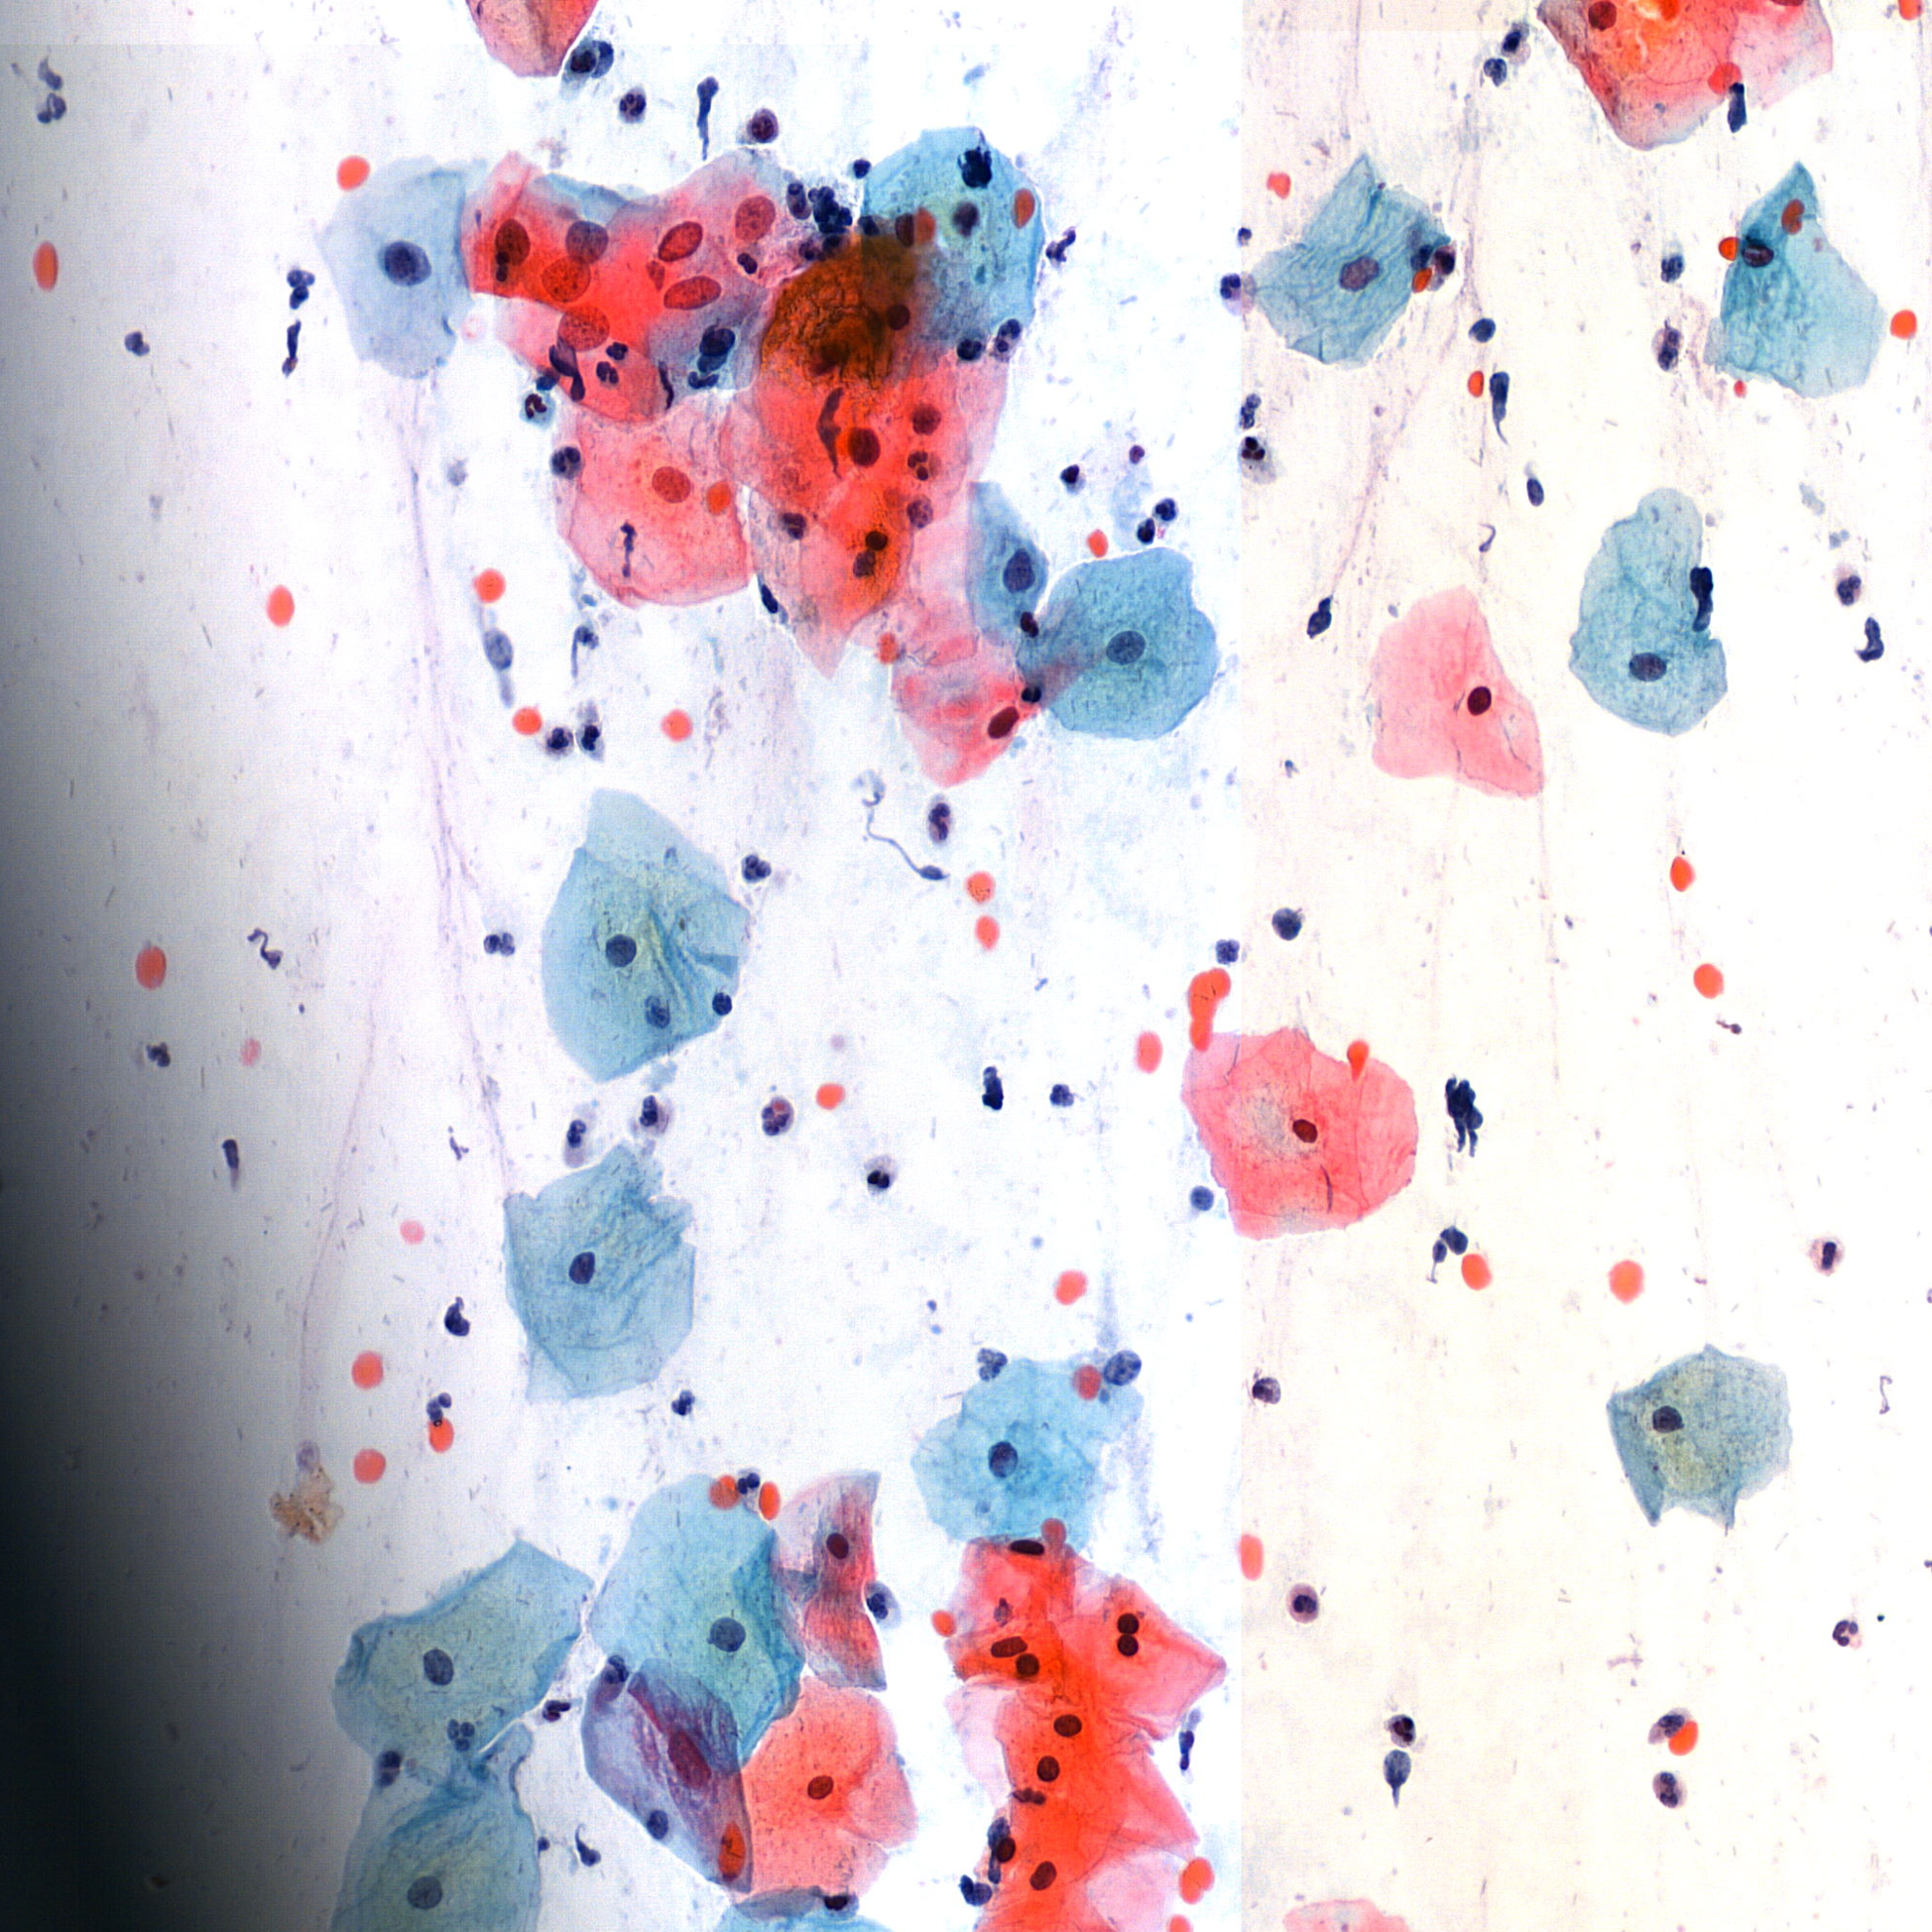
Papanicolaou-stained cervical smear.
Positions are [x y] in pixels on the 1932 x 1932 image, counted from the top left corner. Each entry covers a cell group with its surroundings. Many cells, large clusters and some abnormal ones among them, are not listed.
Normal, NILM at [1349 266]
Normal, NILM at [1781 284]
Normal, NILM at [1647 613]
Normal, NILM at [1457 694]
Normal, NILM at [646 936]
Normal, NILM at [1302 1131]
Normal, NILM at [600 1271]
Normal, NILM at [1700 1433]
Normal, NILM at [1028 1459]
Normal, NILM at [484 1640]